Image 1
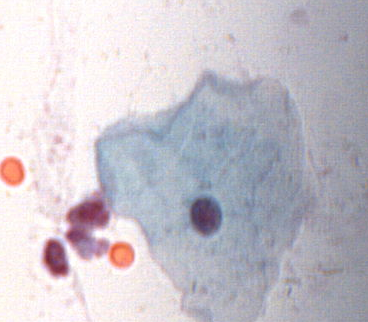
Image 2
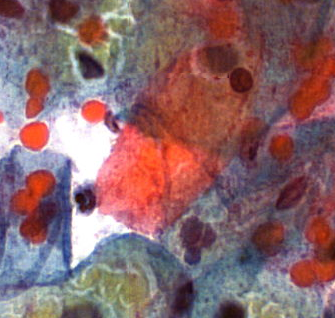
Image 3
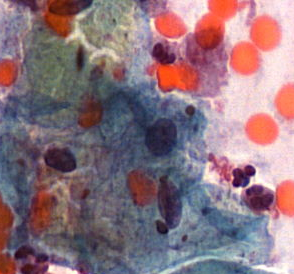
Cervical cytology (conventional smear), Papanicolaou stain.
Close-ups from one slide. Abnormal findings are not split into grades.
Image 1: negative for intraepithelial lesion or malignancy (NILM)
Image 2: negative for intraepithelial lesion or malignancy (NILM)
Image 3: negative for intraepithelial lesion or malignancy (NILM)